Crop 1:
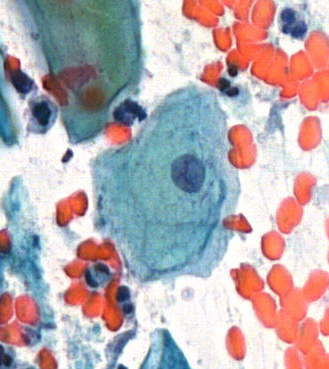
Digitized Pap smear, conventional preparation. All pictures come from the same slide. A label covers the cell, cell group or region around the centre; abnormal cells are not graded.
Screening result: normal cells (NILM)
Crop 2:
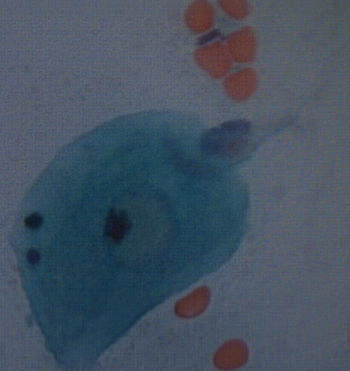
Screening result: normal cells (NILM)
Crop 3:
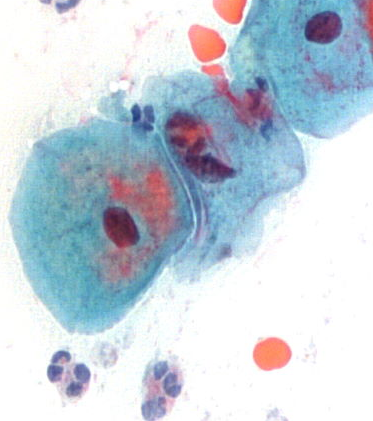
Screening result: normal cells (NILM)
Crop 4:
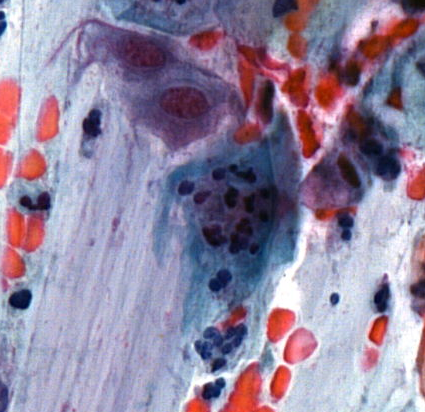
Screening result: epithelial cell abnormality
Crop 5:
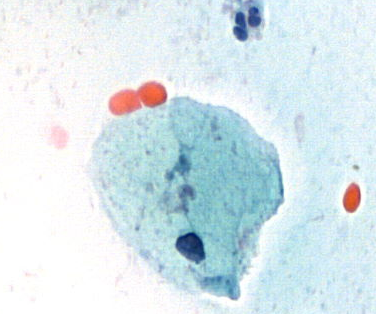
Screening result: normal cells (NILM)